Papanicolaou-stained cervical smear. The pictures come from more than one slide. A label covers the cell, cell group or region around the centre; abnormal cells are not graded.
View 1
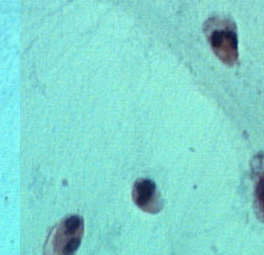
Screening result: unsuitable for assessment
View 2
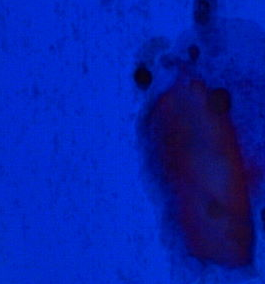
Screening result: unsuitable for assessment
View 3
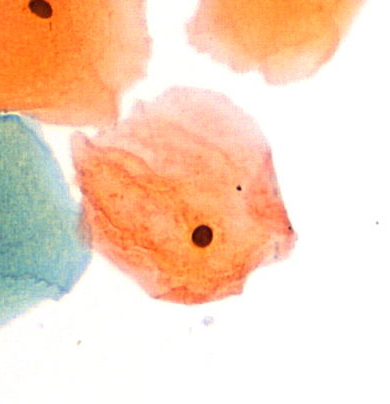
Screening result: normal, NILM